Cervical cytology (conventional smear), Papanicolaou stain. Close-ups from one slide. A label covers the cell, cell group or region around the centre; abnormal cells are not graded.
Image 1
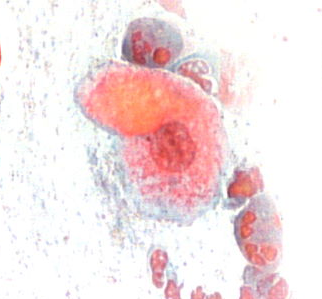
{"screening_result": "abnormal cells (epithelial cell abnormality)"}
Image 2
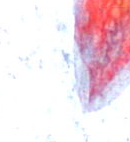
{"screening_result": "not interpretable"}